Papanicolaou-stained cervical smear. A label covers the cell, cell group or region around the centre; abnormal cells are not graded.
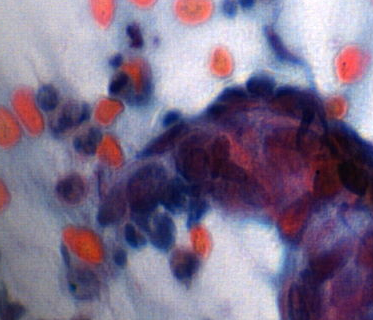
Abnormal cells (epithelial cell abnormality).